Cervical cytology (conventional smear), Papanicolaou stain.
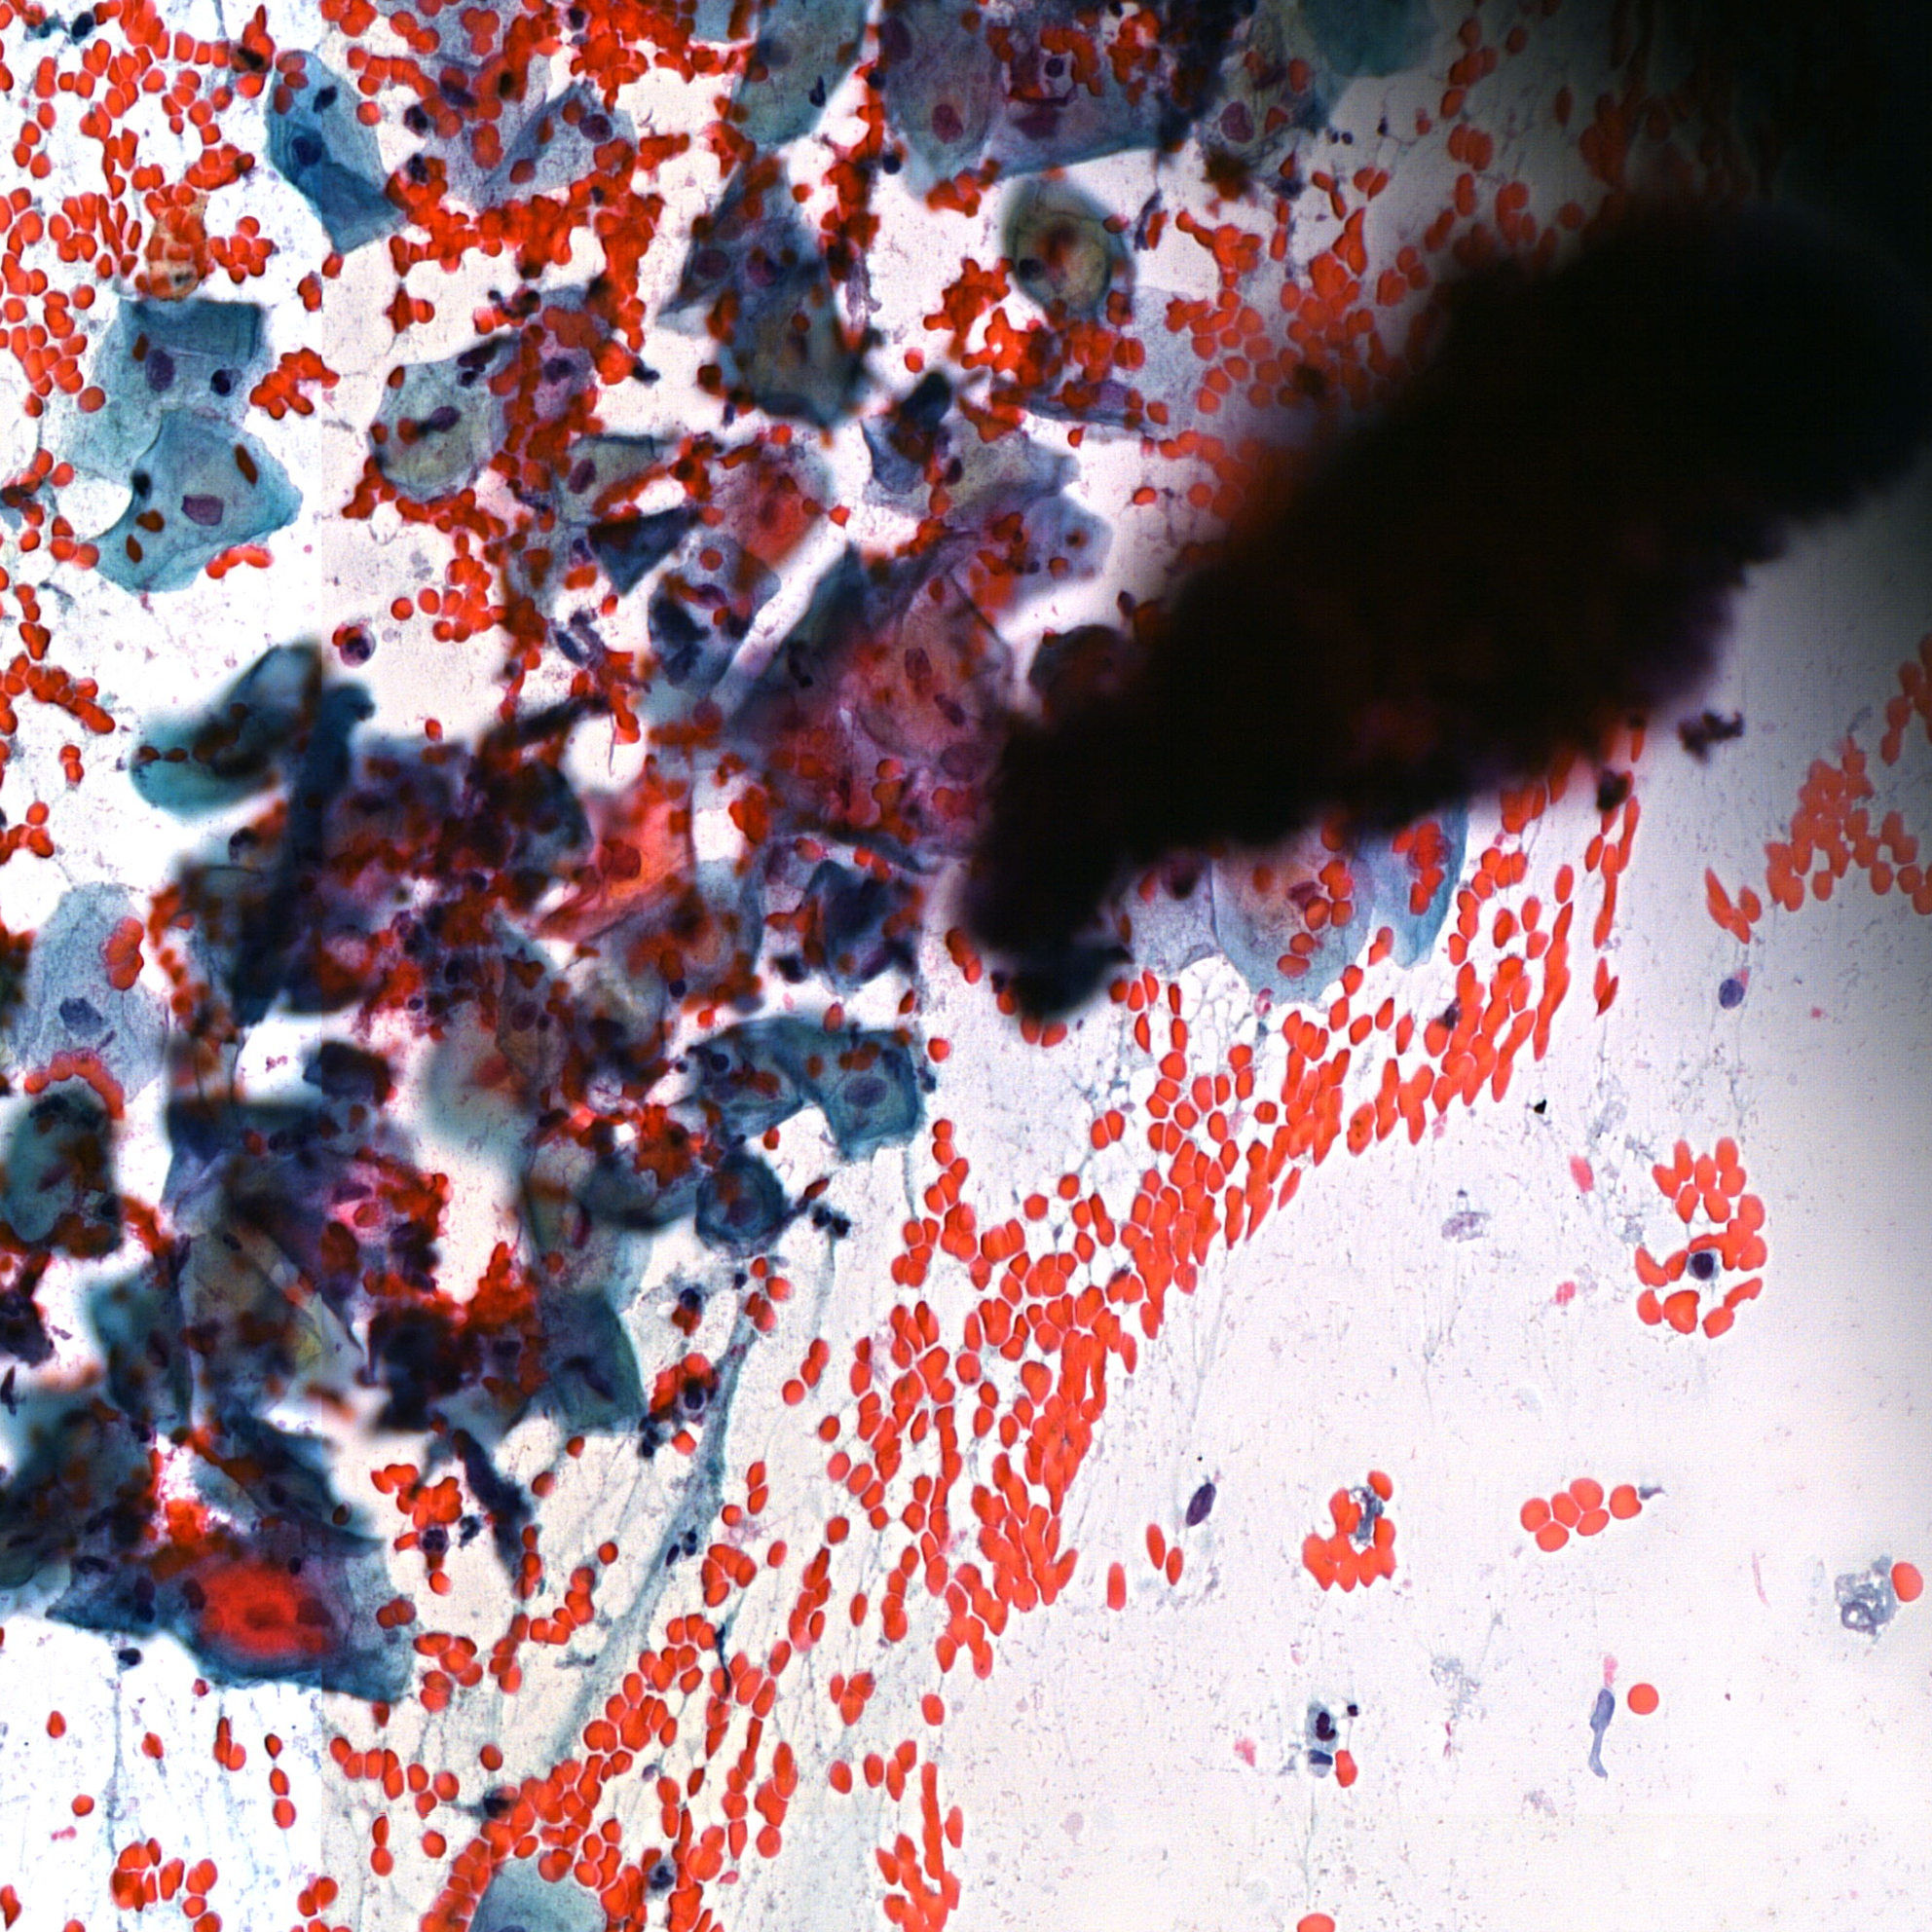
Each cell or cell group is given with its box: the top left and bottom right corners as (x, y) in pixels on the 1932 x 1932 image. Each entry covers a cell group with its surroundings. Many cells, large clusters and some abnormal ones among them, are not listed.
Abnormal epithelial cells: (490, 349), (739, 564); (458, 353), (662, 562); (489, 570), (693, 786)
Negative for intraepithelial lesion or malignancy (NILM): (455, 0), (951, 220); (596, 933), (1027, 1239); (0, 1165), (306, 1515)